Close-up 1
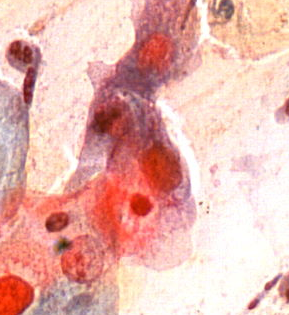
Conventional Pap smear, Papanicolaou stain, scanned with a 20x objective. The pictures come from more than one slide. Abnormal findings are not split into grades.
Screening result: abnormal epithelial cells
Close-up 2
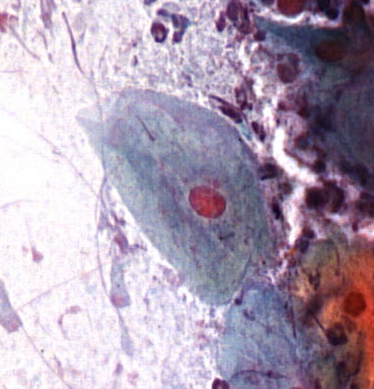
Screening result: normal cells (NILM)
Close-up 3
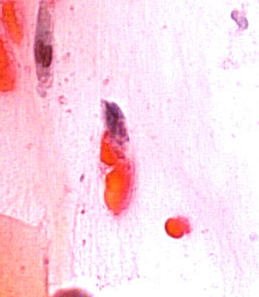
Screening result: unsuitable for assessment
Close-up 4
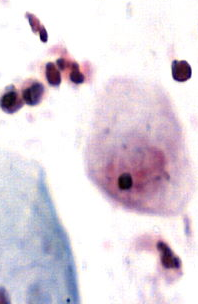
Screening result: normal cells (NILM)
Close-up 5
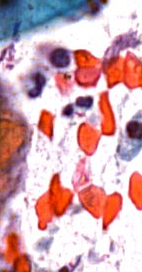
Screening result: unsuitable for assessment
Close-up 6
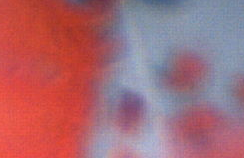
Screening result: unsuitable for assessment